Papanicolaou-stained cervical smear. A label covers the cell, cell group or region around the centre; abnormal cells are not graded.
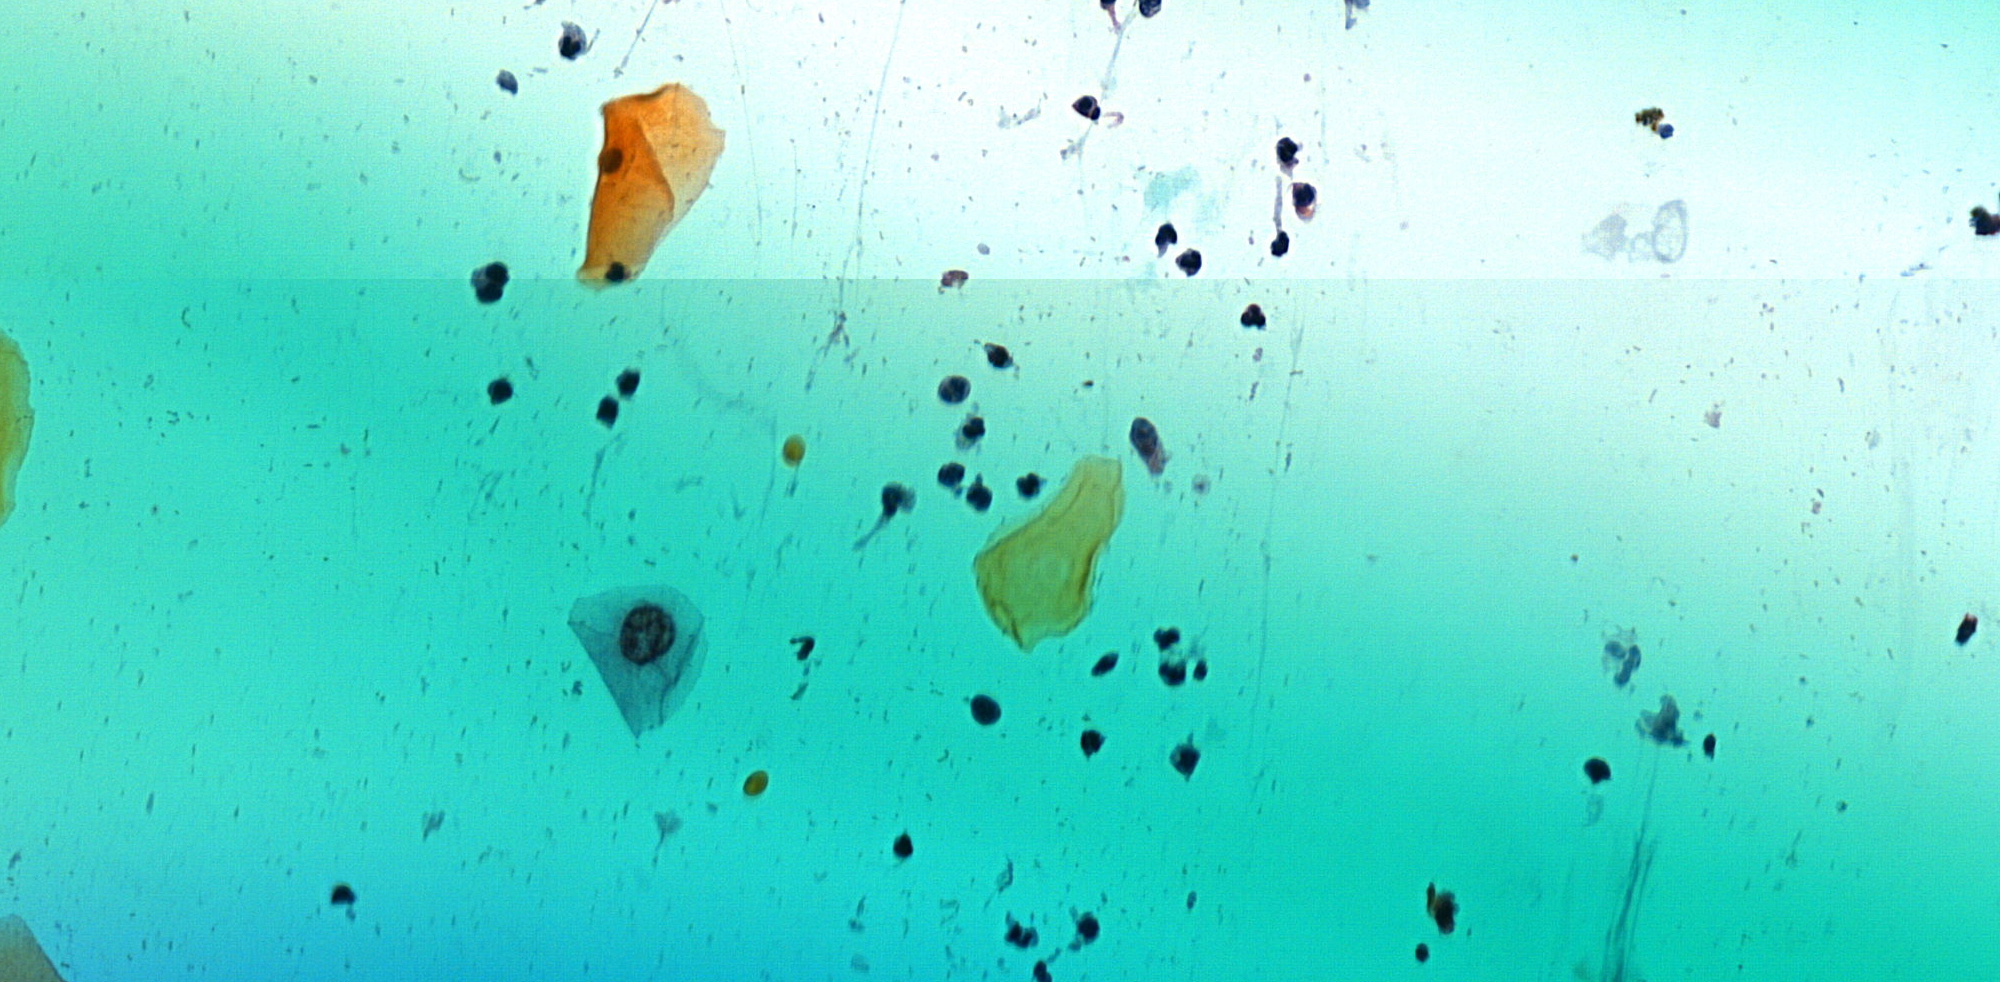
Screening result: epithelial cell abnormality